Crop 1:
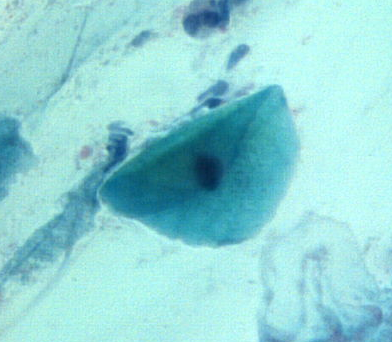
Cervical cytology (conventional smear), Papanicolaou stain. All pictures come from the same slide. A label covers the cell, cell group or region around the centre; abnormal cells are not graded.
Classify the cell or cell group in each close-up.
Classified as normal, NILM.
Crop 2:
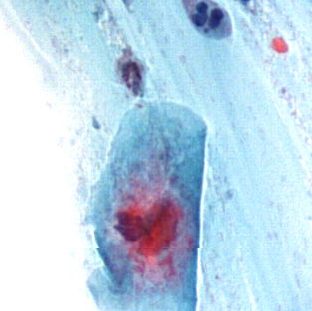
Classified as normal, NILM.
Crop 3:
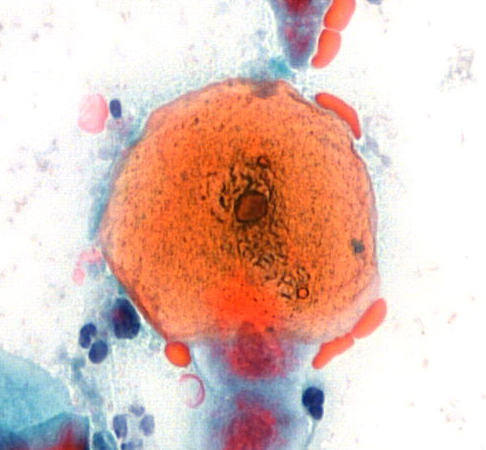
Normal, NILM.
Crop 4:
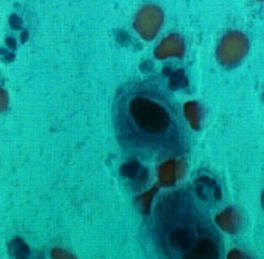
Interpretation: abnormal cells (epithelial cell abnormality).
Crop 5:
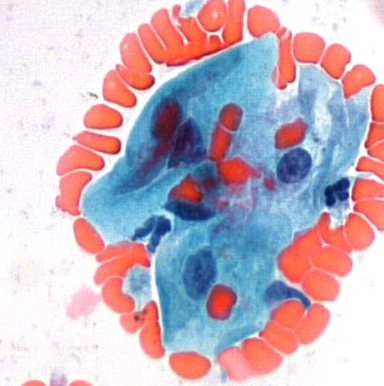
Read as abnormal cells (epithelial cell abnormality).